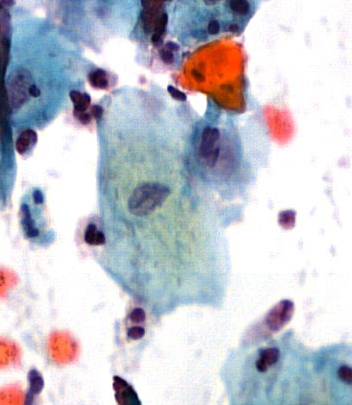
Cervical cytology (conventional smear), Papanicolaou stain.
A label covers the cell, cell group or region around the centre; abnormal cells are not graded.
Seen here: normal, NILM.